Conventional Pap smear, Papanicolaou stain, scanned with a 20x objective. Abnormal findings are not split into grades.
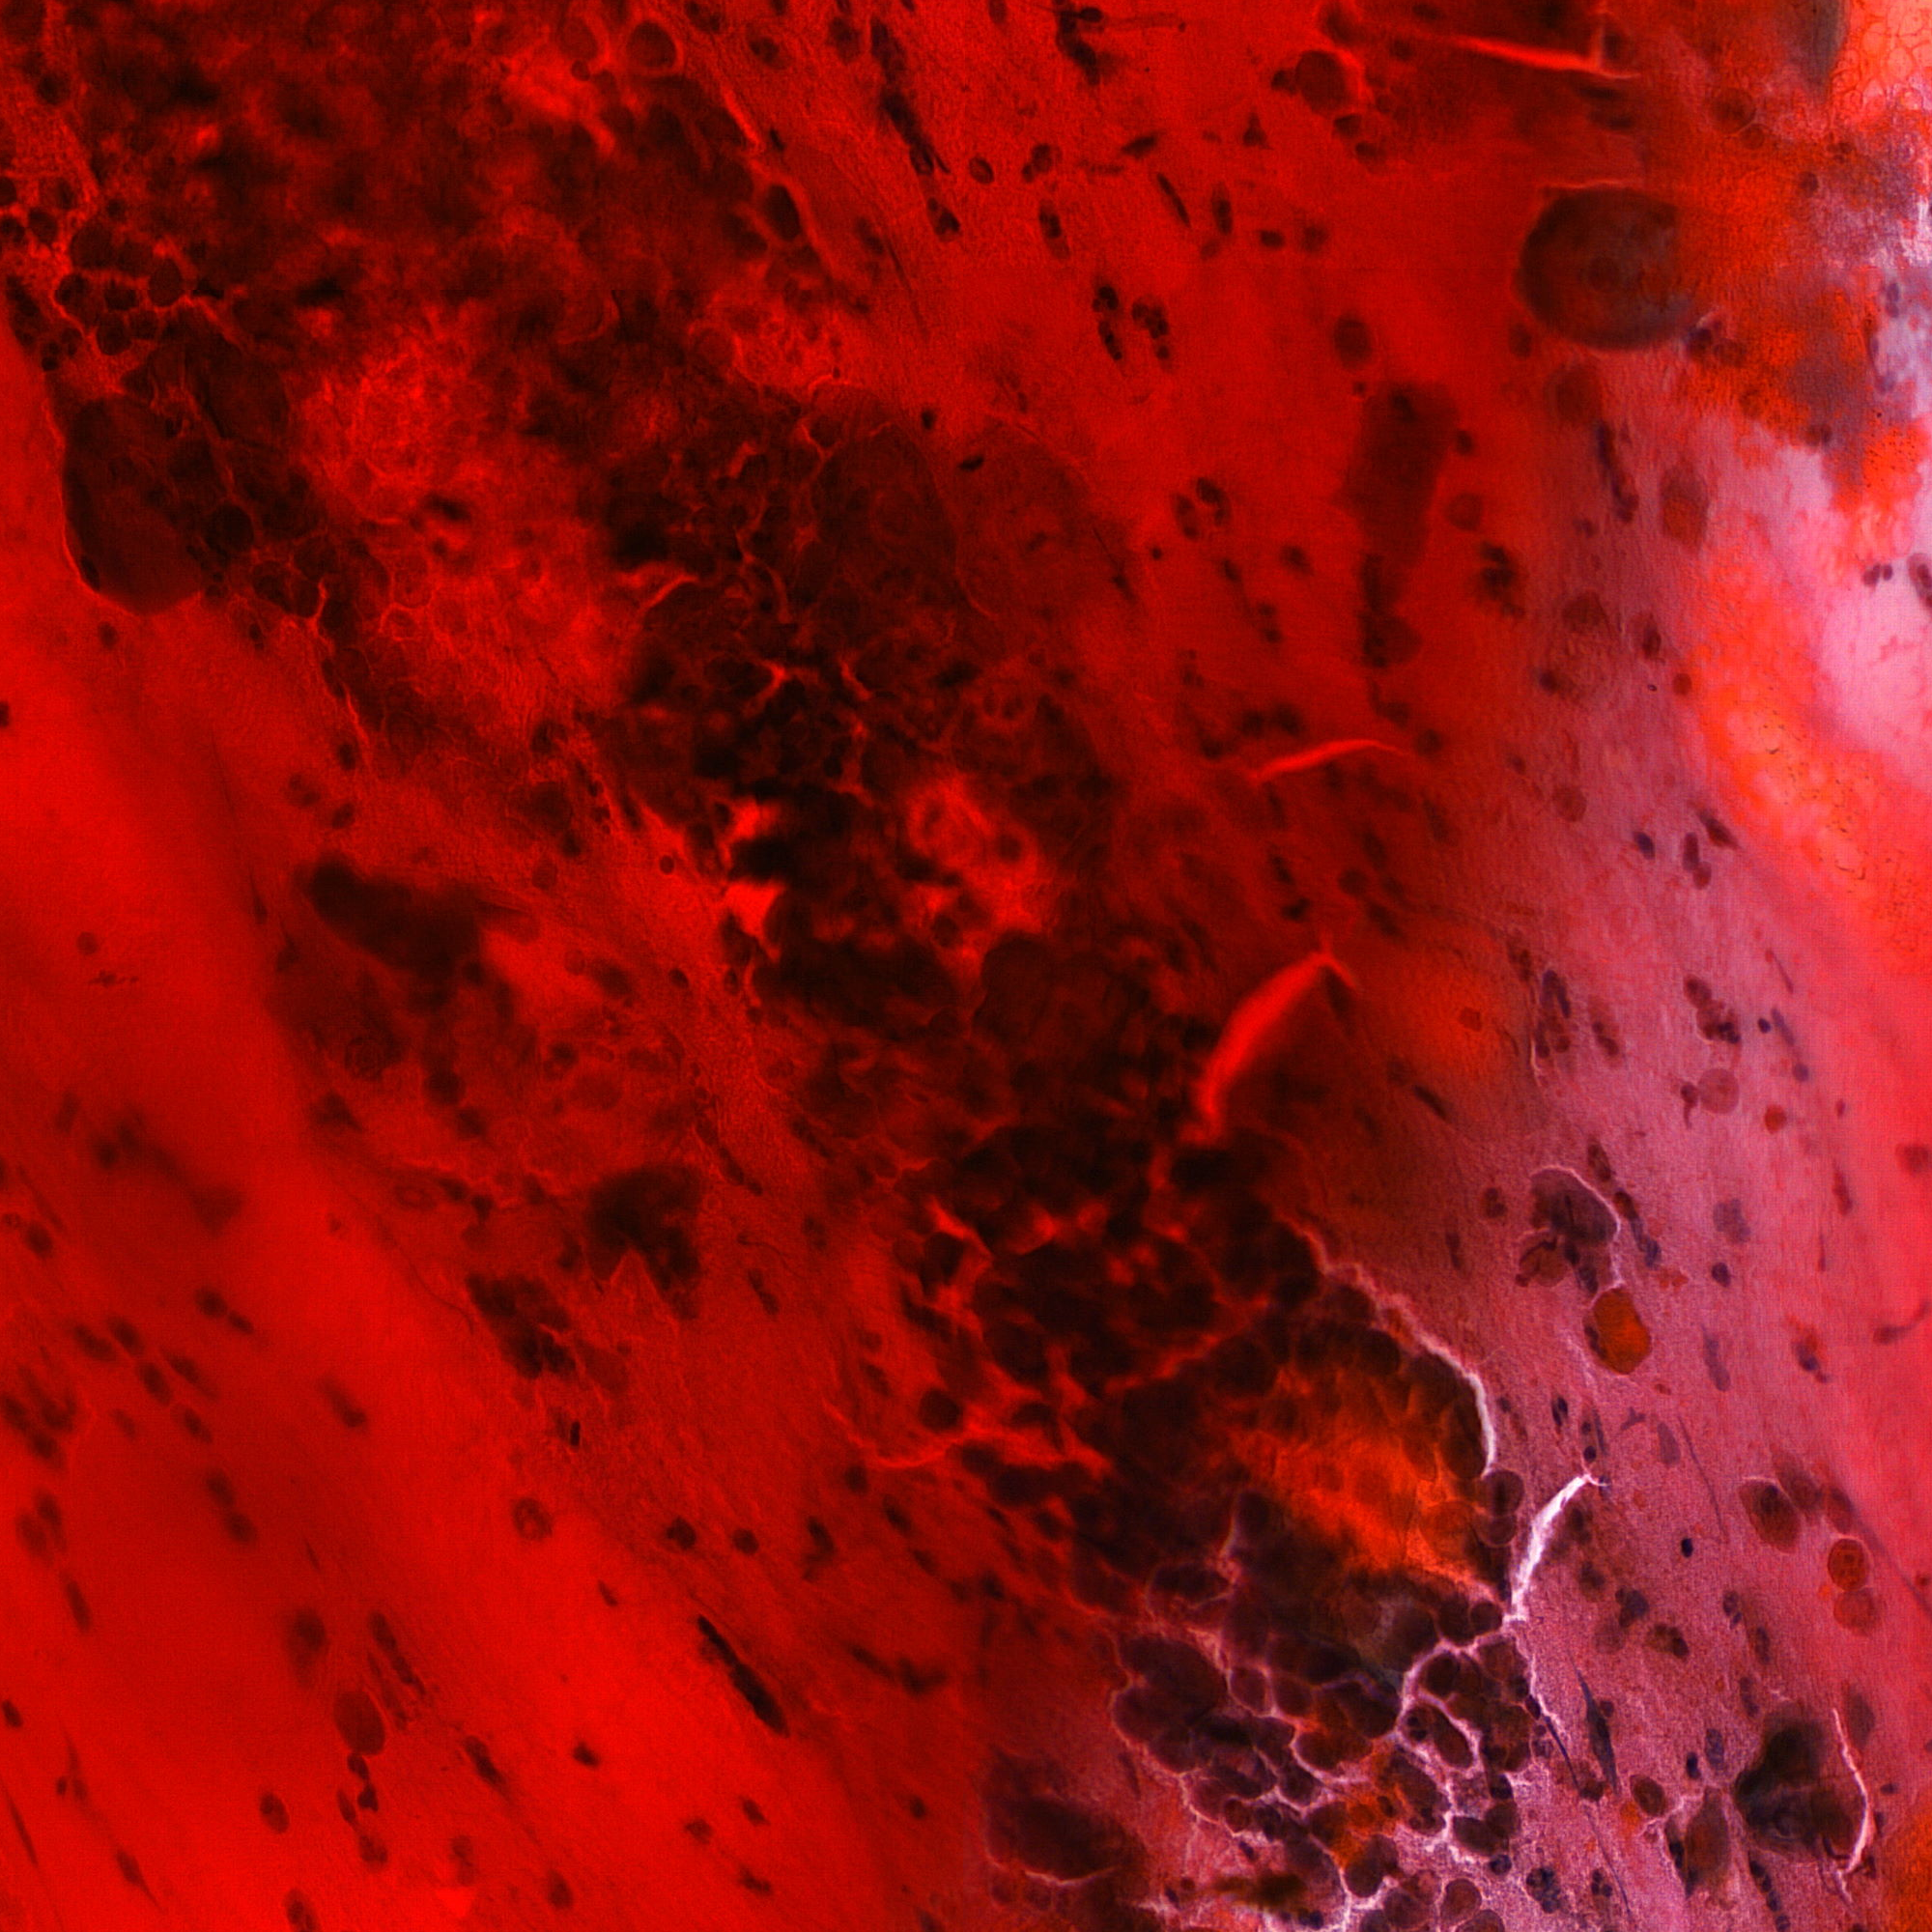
{"screening_result": "not interpretable"}